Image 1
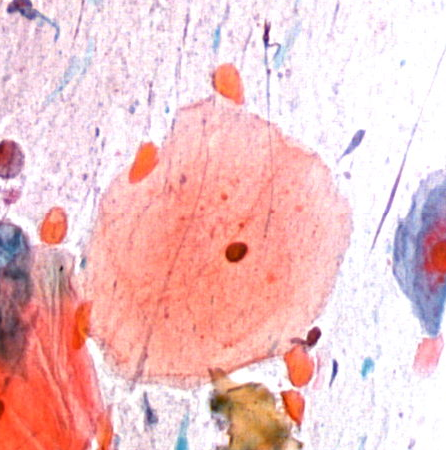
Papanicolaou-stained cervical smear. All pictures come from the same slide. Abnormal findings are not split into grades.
Screening result: normal cells (NILM)
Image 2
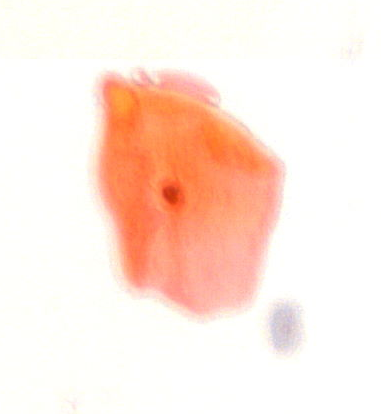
Screening result: normal cells (NILM)
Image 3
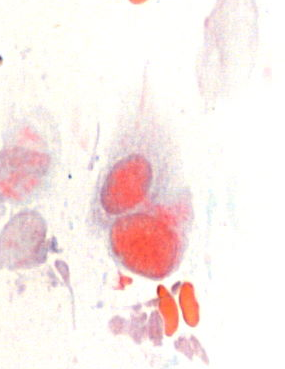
Screening result: epithelial cell abnormality
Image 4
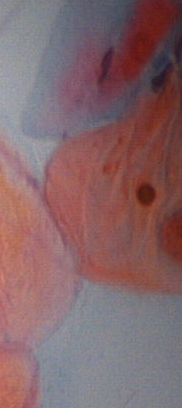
Screening result: normal cells (NILM)
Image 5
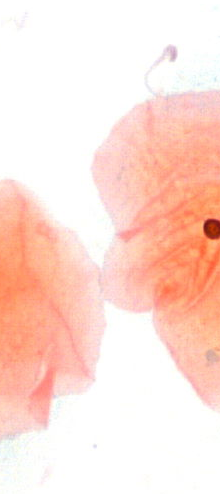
Screening result: normal cells (NILM)
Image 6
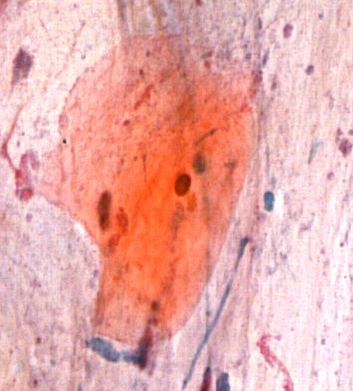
Screening result: normal cells (NILM)
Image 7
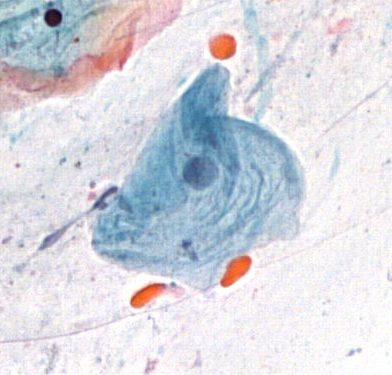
Screening result: normal cells (NILM)
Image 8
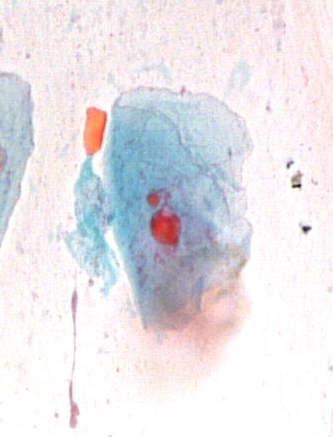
Screening result: normal cells (NILM)